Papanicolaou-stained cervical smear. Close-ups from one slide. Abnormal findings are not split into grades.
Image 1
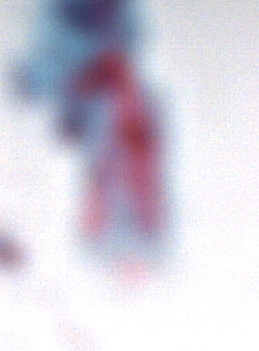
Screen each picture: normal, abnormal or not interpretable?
Unsuitable for assessment.
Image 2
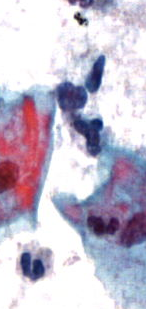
Interpretation: unsuitable for assessment.
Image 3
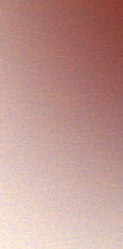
Interpretation: unsuitable for assessment.
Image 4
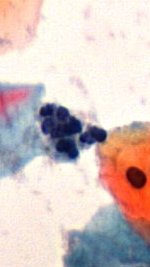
Seen here: normal, NILM.
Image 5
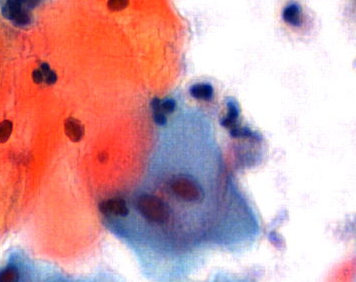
Classified as unsuitable for assessment.